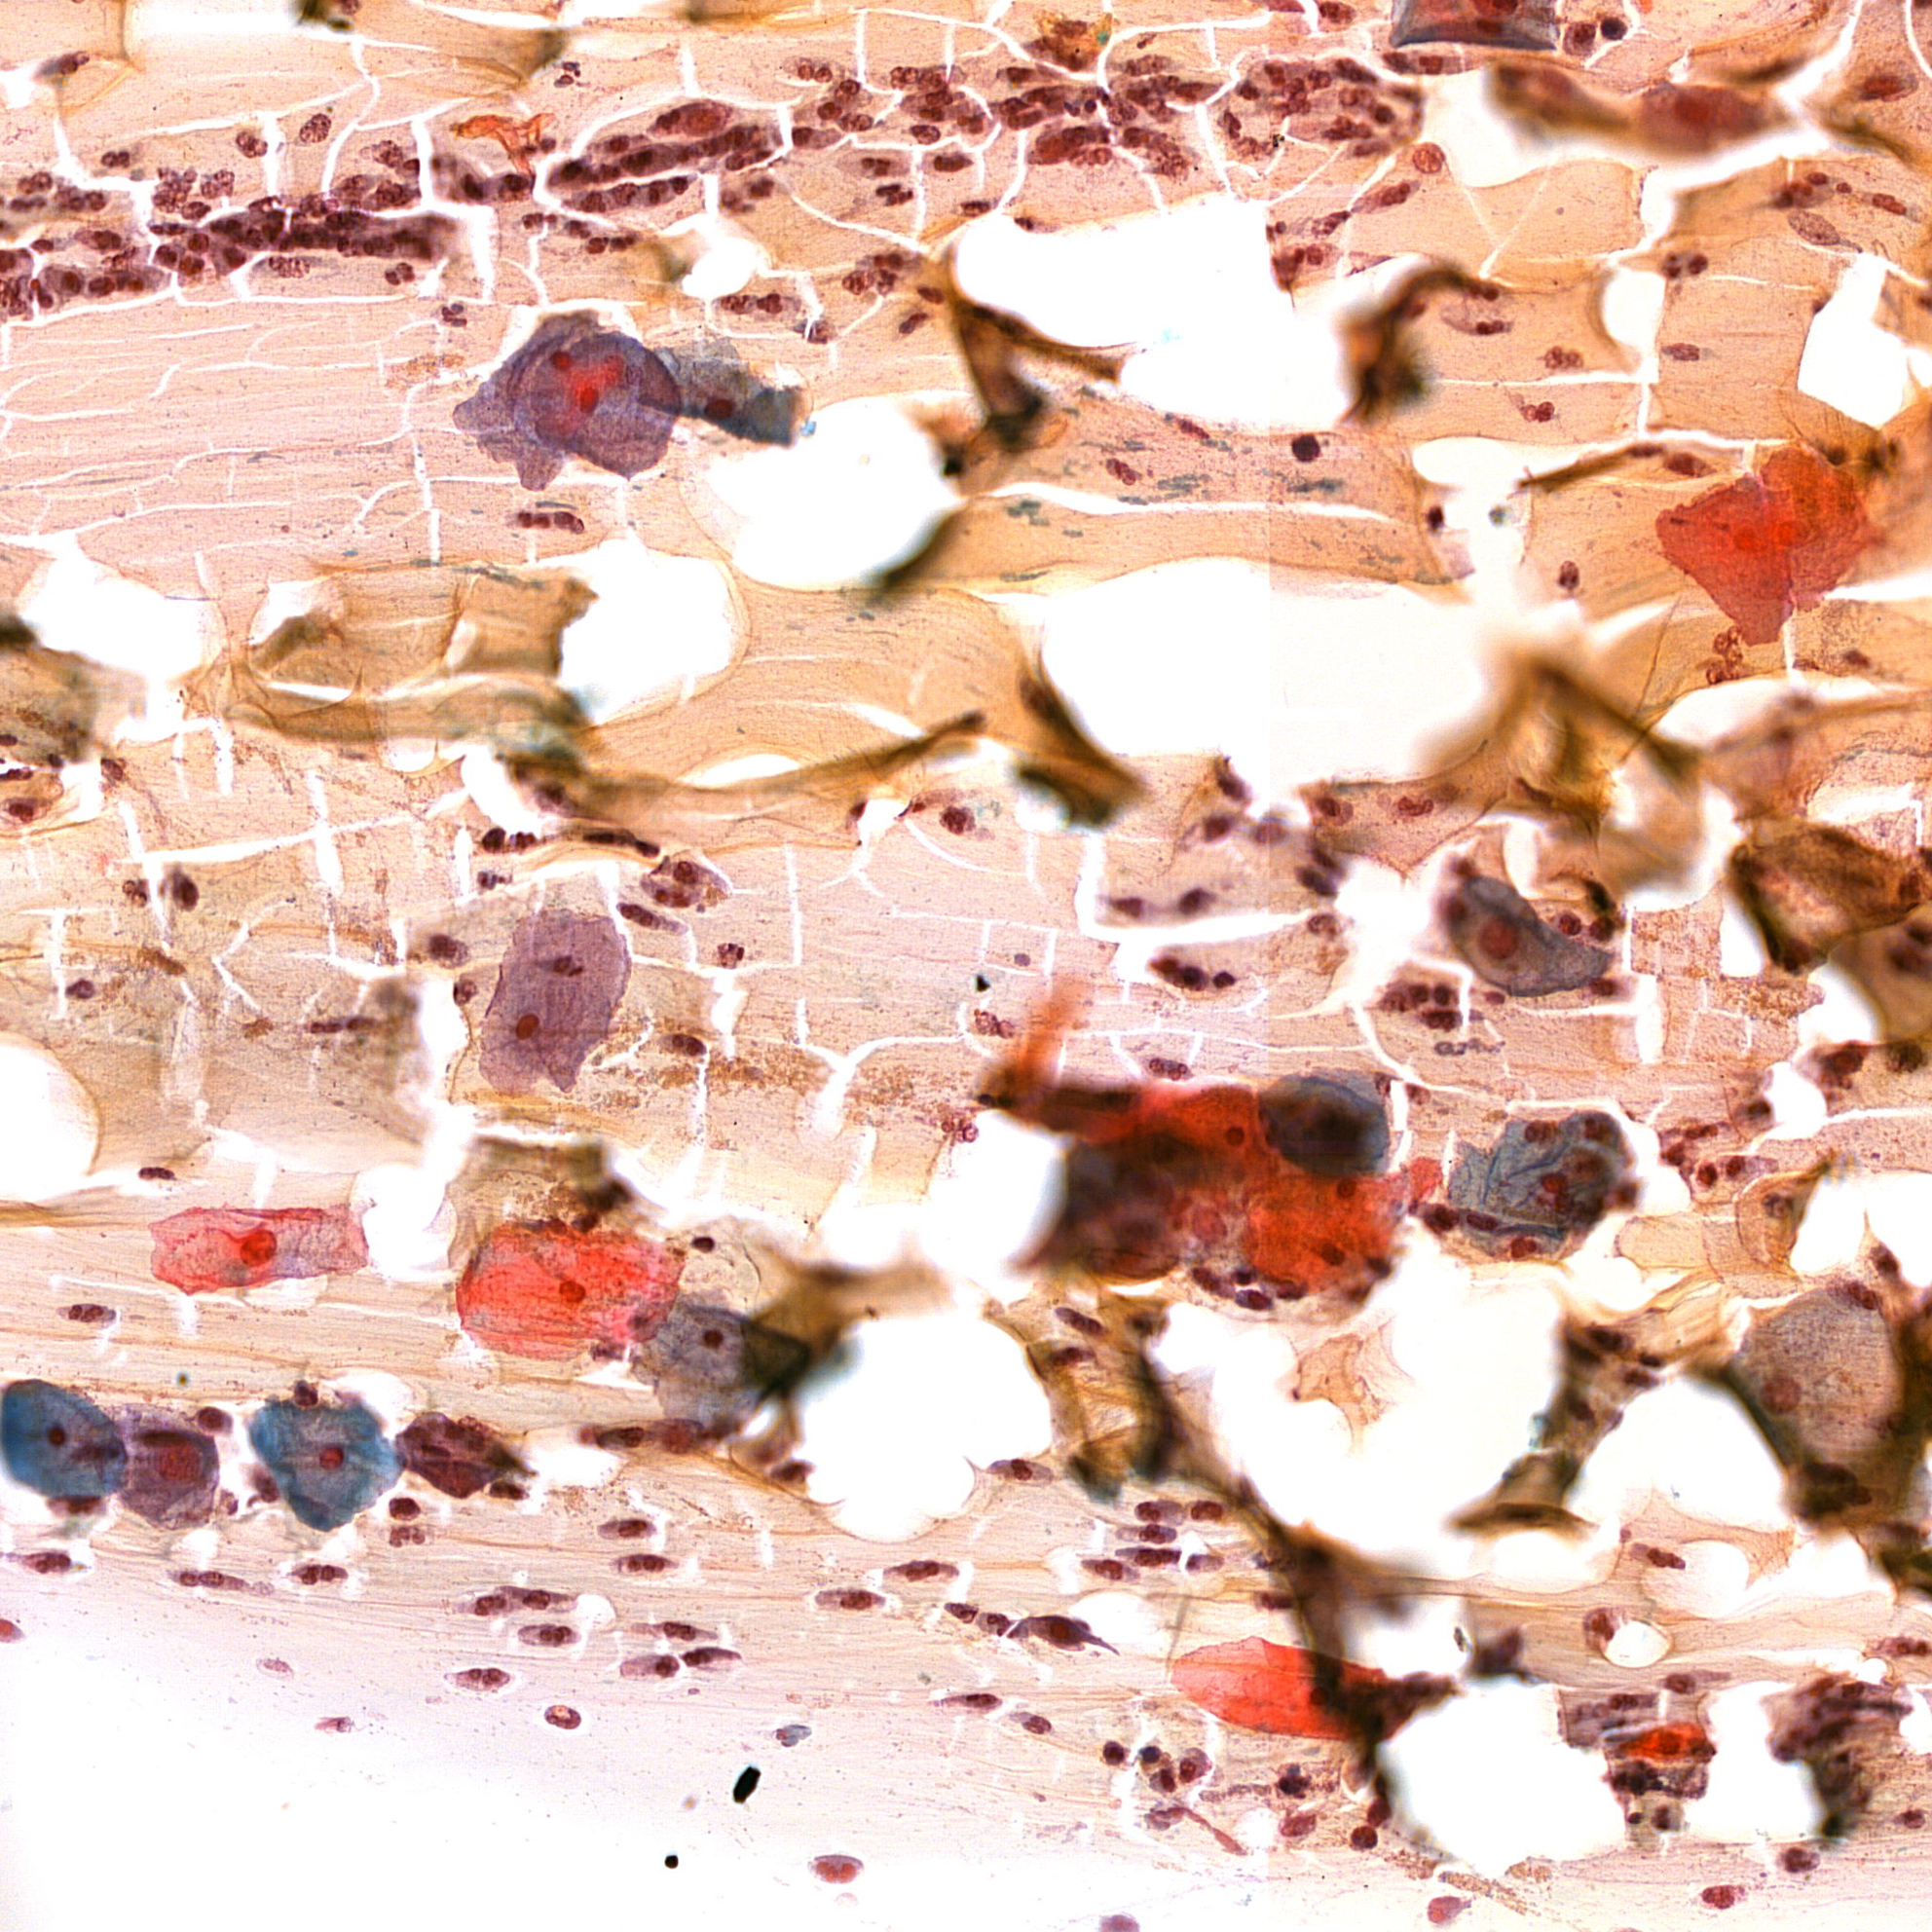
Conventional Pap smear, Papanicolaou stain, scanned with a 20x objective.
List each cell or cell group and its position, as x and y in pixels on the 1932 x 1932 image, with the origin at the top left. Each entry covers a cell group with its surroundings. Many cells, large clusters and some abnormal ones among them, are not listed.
Epithelial cell abnormality: x=63, y=1436
Normal cells (NILM): x=1577, y=804; x=565, y=987; x=600, y=1258; x=365, y=1349